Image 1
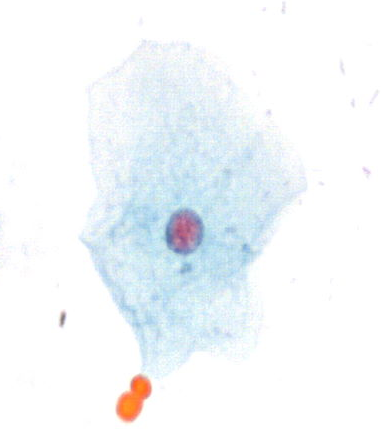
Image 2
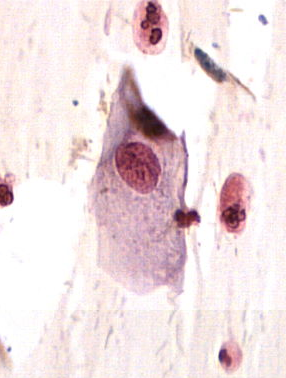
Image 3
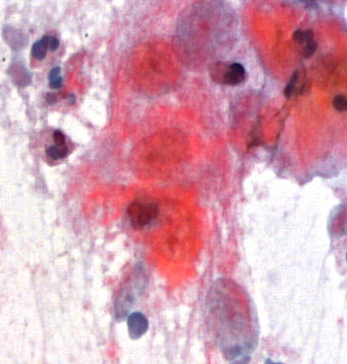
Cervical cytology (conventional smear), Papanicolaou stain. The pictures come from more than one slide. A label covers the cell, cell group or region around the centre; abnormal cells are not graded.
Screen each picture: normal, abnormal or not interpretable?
Image 1: negative for intraepithelial lesion or malignancy (NILM)
Image 2: negative for intraepithelial lesion or malignancy (NILM)
Image 3: epithelial cell abnormality